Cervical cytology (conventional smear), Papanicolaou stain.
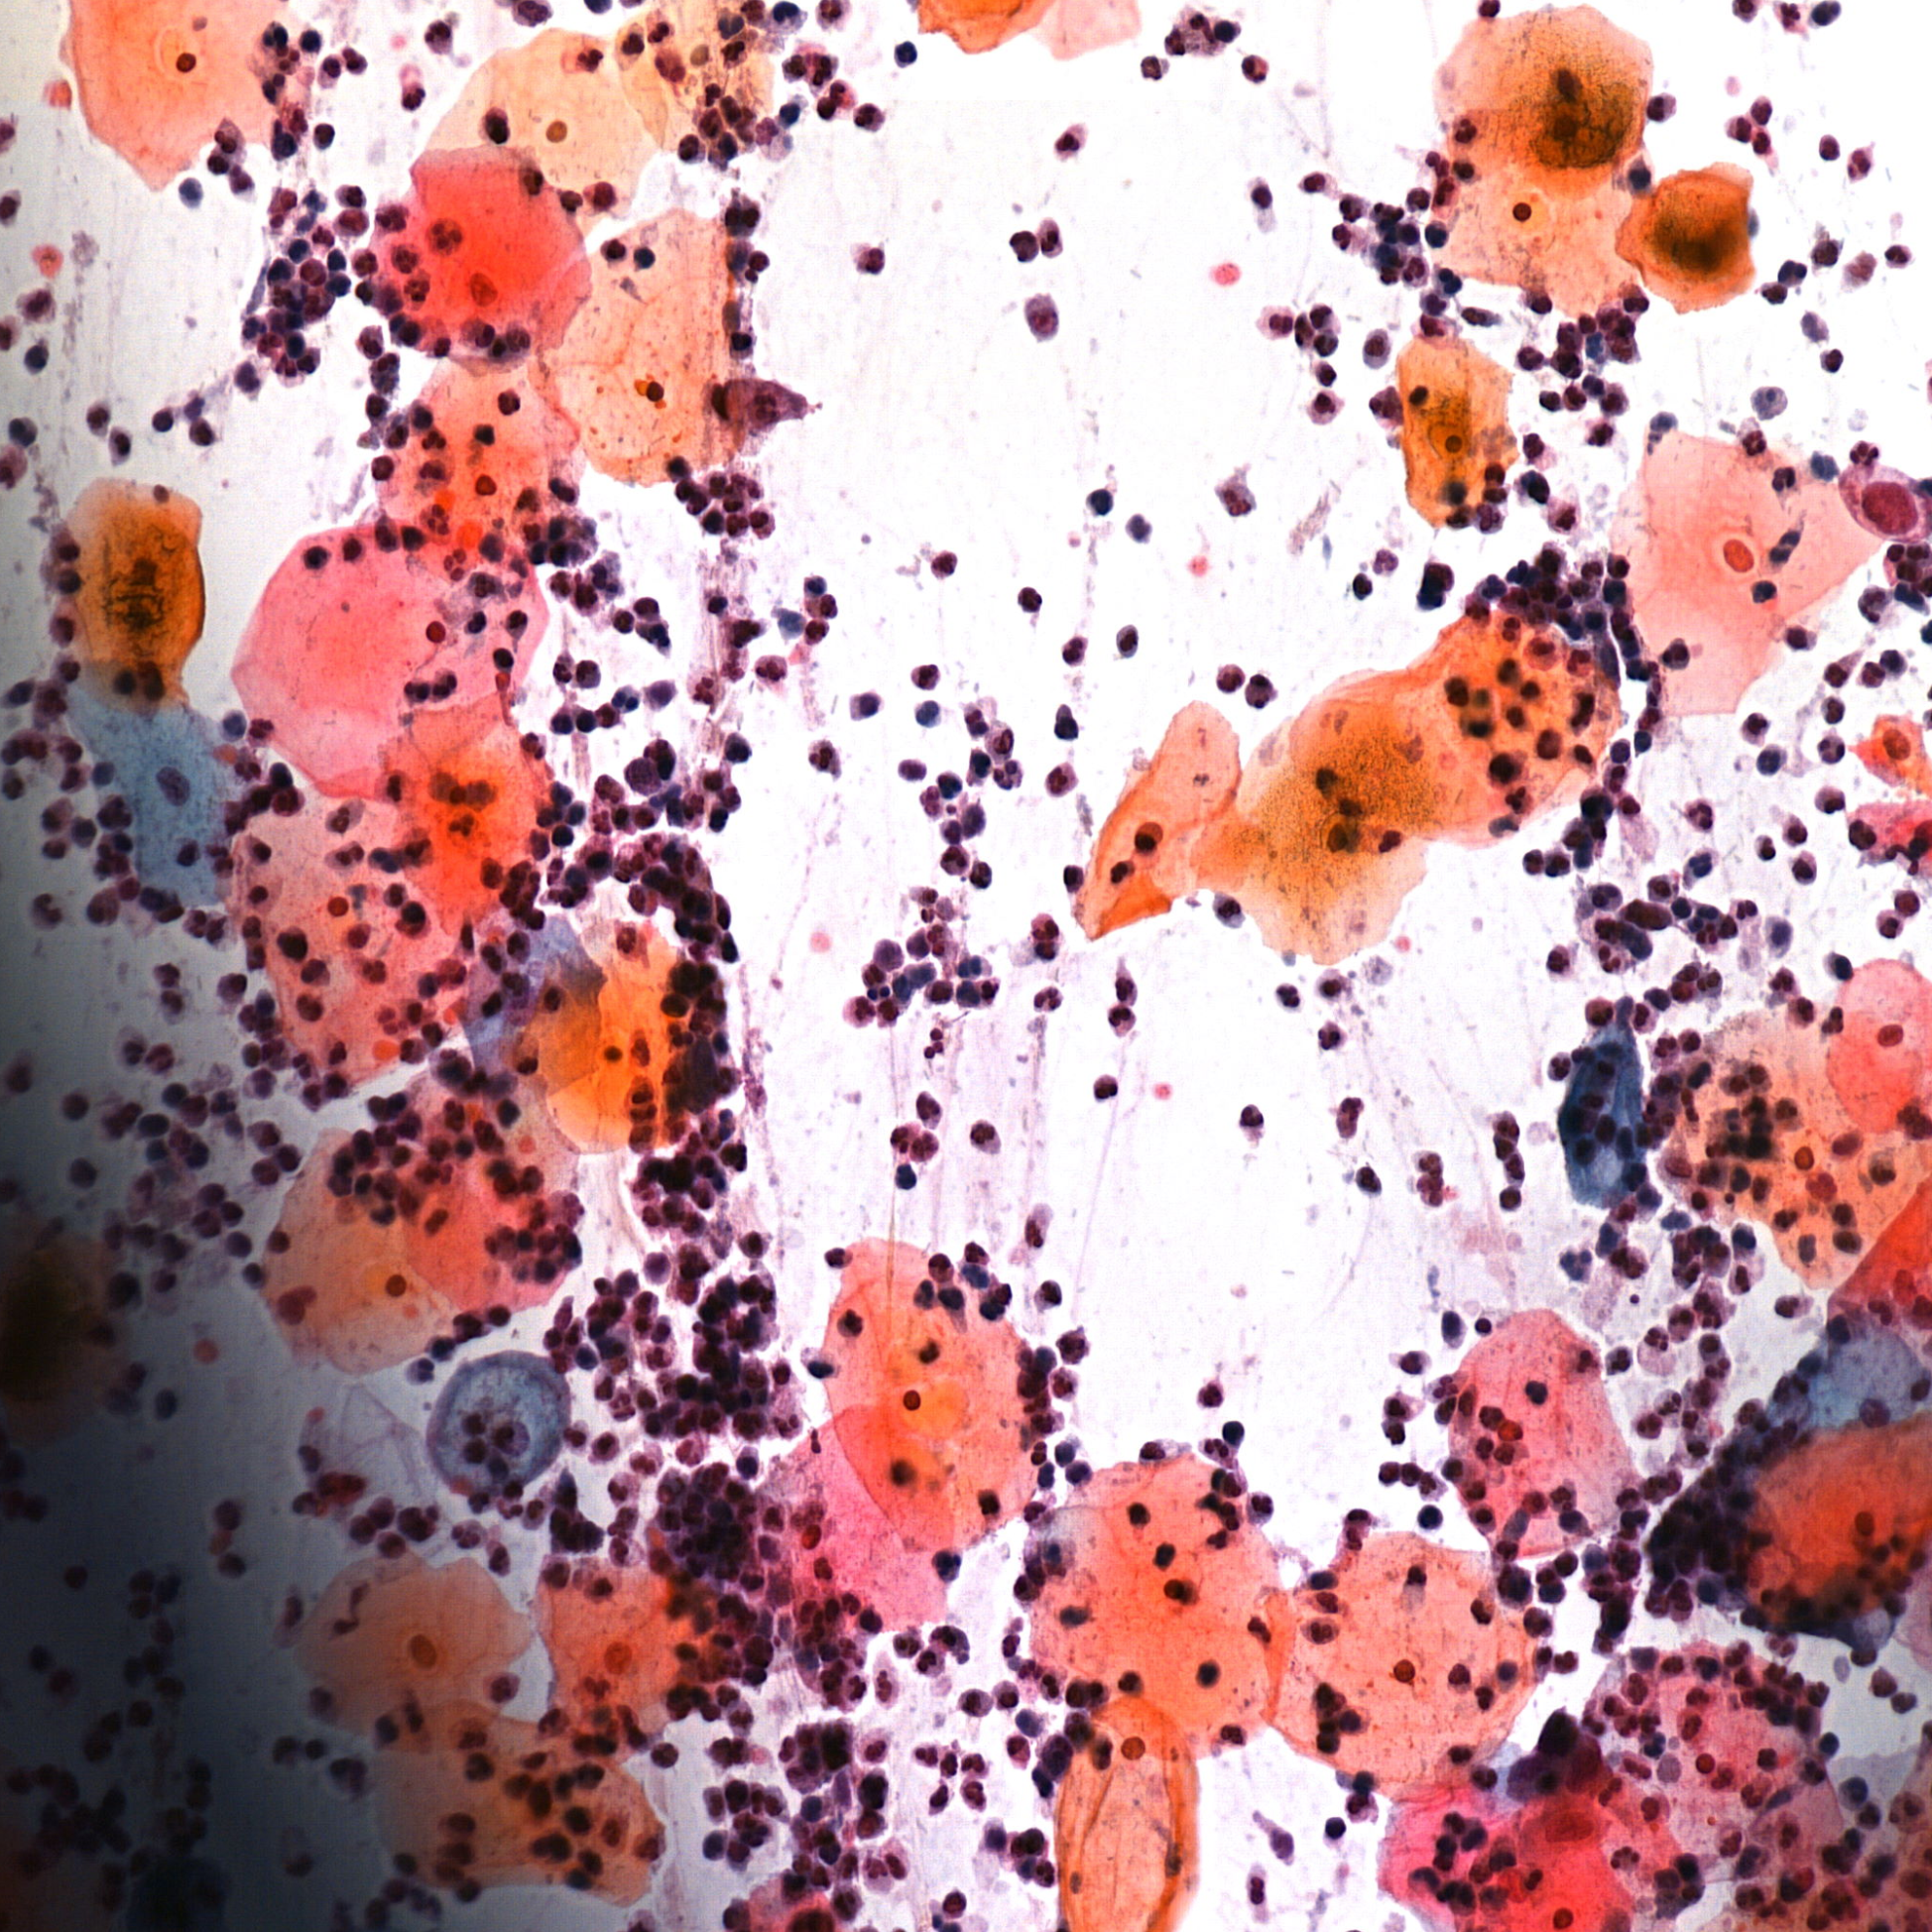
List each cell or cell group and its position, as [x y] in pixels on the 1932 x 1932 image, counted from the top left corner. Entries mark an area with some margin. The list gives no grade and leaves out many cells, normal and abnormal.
Normal cells (NILM) at [545 63]
Normal cells (NILM) at [191 96]
Normal cells (NILM) at [709 98]
Normal cells (NILM) at [1605 202]
Normal cells (NILM) at [1447 429]
Normal cells (NILM) at [1532 1377]
Normal cells (NILM) at [496 1424]
Normal cells (NILM) at [1799 1536]